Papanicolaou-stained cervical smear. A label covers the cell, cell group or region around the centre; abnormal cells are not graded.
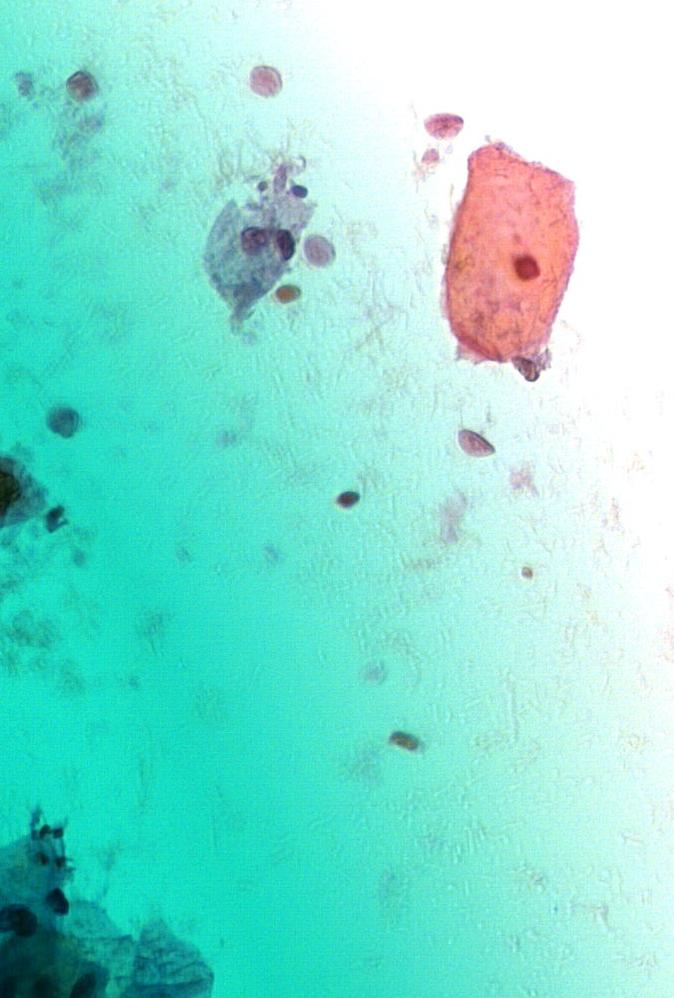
Screening result: normal, NILM